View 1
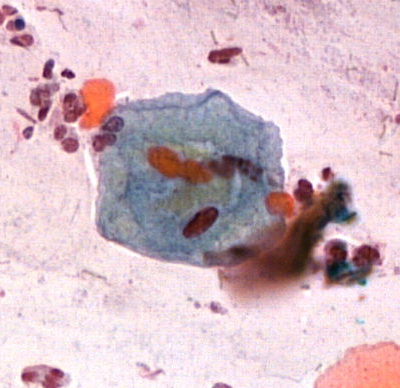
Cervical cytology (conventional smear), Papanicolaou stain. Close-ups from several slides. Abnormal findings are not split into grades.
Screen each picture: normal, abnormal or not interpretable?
Classified as negative for intraepithelial lesion or malignancy (NILM).
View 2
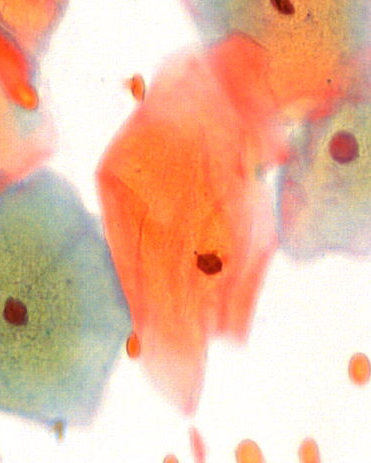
Classified as negative for intraepithelial lesion or malignancy (NILM).
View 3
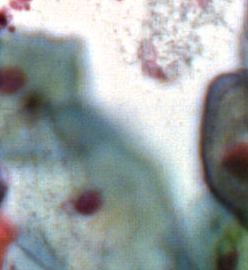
Seen here: not suitable for evaluation.
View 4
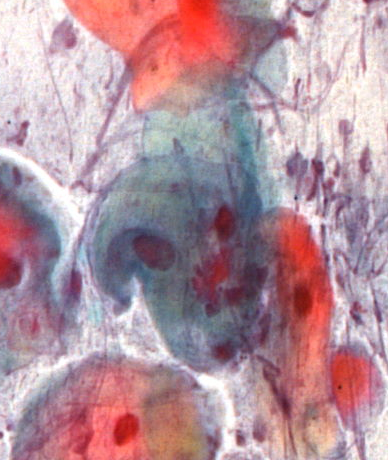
Read as negative for intraepithelial lesion or malignancy (NILM).
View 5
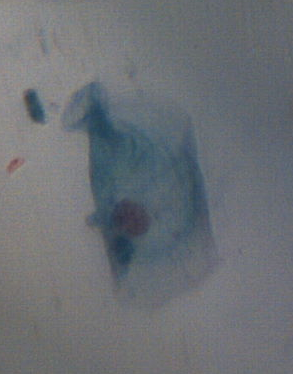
Interpretation: not suitable for evaluation.
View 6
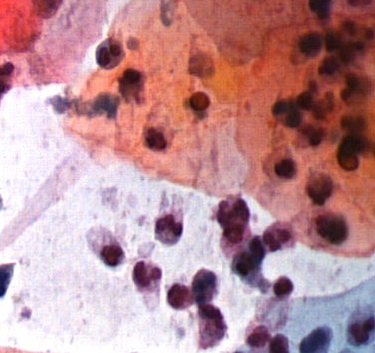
Negative for intraepithelial lesion or malignancy (NILM).